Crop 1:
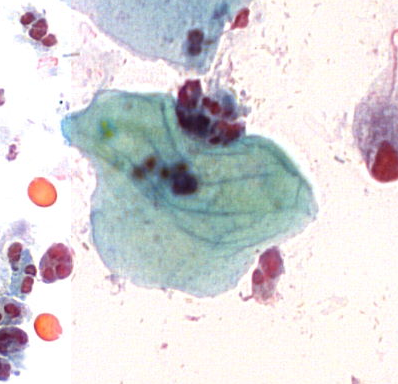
Digitized Pap smear, conventional preparation.
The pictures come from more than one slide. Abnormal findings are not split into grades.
{"screening_result": "normal cells (NILM)"}
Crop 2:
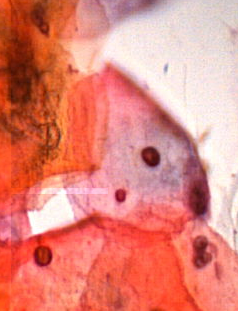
{"screening_result": "normal cells (NILM)"}
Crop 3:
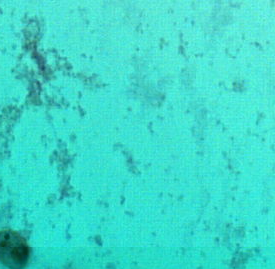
{"screening_result": "not interpretable"}
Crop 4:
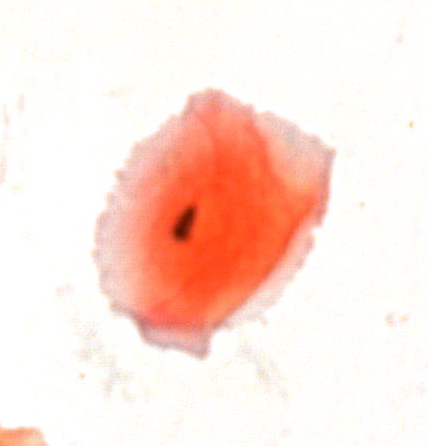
{"screening_result": "normal cells (NILM)"}